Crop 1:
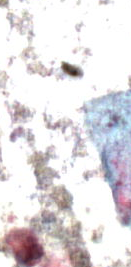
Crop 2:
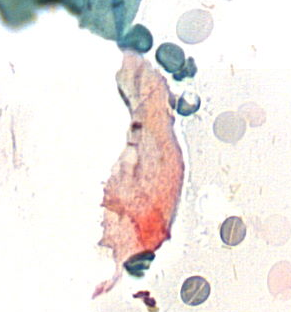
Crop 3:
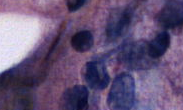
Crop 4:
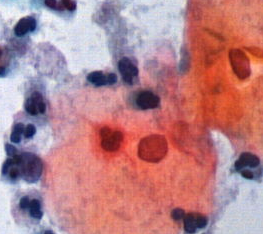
Conventional Pap smear, Papanicolaou stain, scanned with a 20x objective.
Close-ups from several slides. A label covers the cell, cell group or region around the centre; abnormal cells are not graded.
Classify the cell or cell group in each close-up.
Crop 1: unsuitable for assessment
Crop 2: unsuitable for assessment
Crop 3: normal cells (NILM)
Crop 4: normal cells (NILM)